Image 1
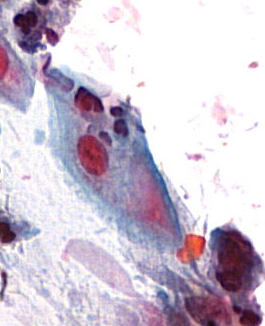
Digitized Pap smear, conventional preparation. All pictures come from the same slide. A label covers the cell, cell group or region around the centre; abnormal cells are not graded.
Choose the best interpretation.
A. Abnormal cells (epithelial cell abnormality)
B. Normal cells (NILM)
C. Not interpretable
B. Normal cells (NILM)
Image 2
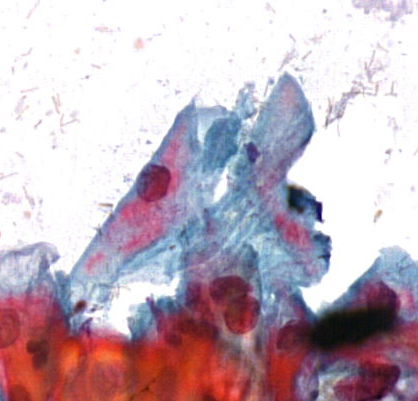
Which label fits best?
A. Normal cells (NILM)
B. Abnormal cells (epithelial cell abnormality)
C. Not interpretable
A. Normal cells (NILM)
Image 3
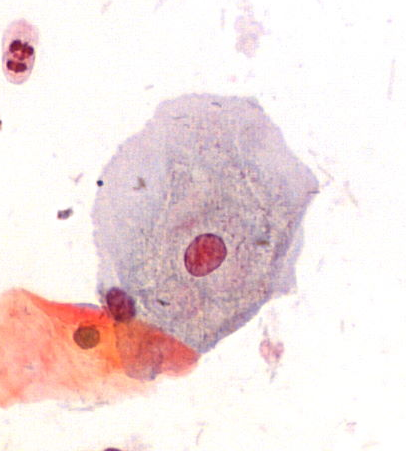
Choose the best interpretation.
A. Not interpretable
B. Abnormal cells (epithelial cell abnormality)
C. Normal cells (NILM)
C. Normal cells (NILM)